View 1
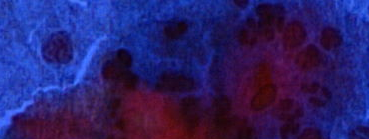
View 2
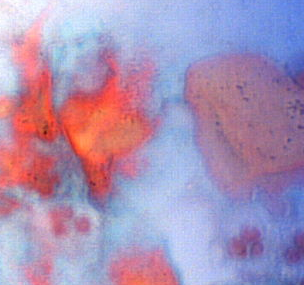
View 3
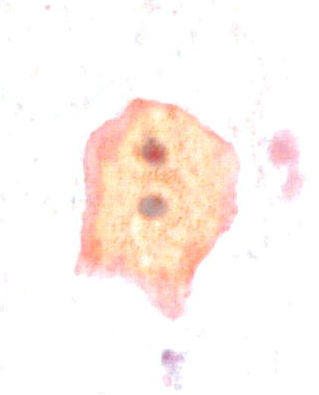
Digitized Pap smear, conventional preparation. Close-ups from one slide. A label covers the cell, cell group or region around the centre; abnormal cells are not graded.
View 1: not suitable for evaluation
View 2: not suitable for evaluation
View 3: normal, NILM